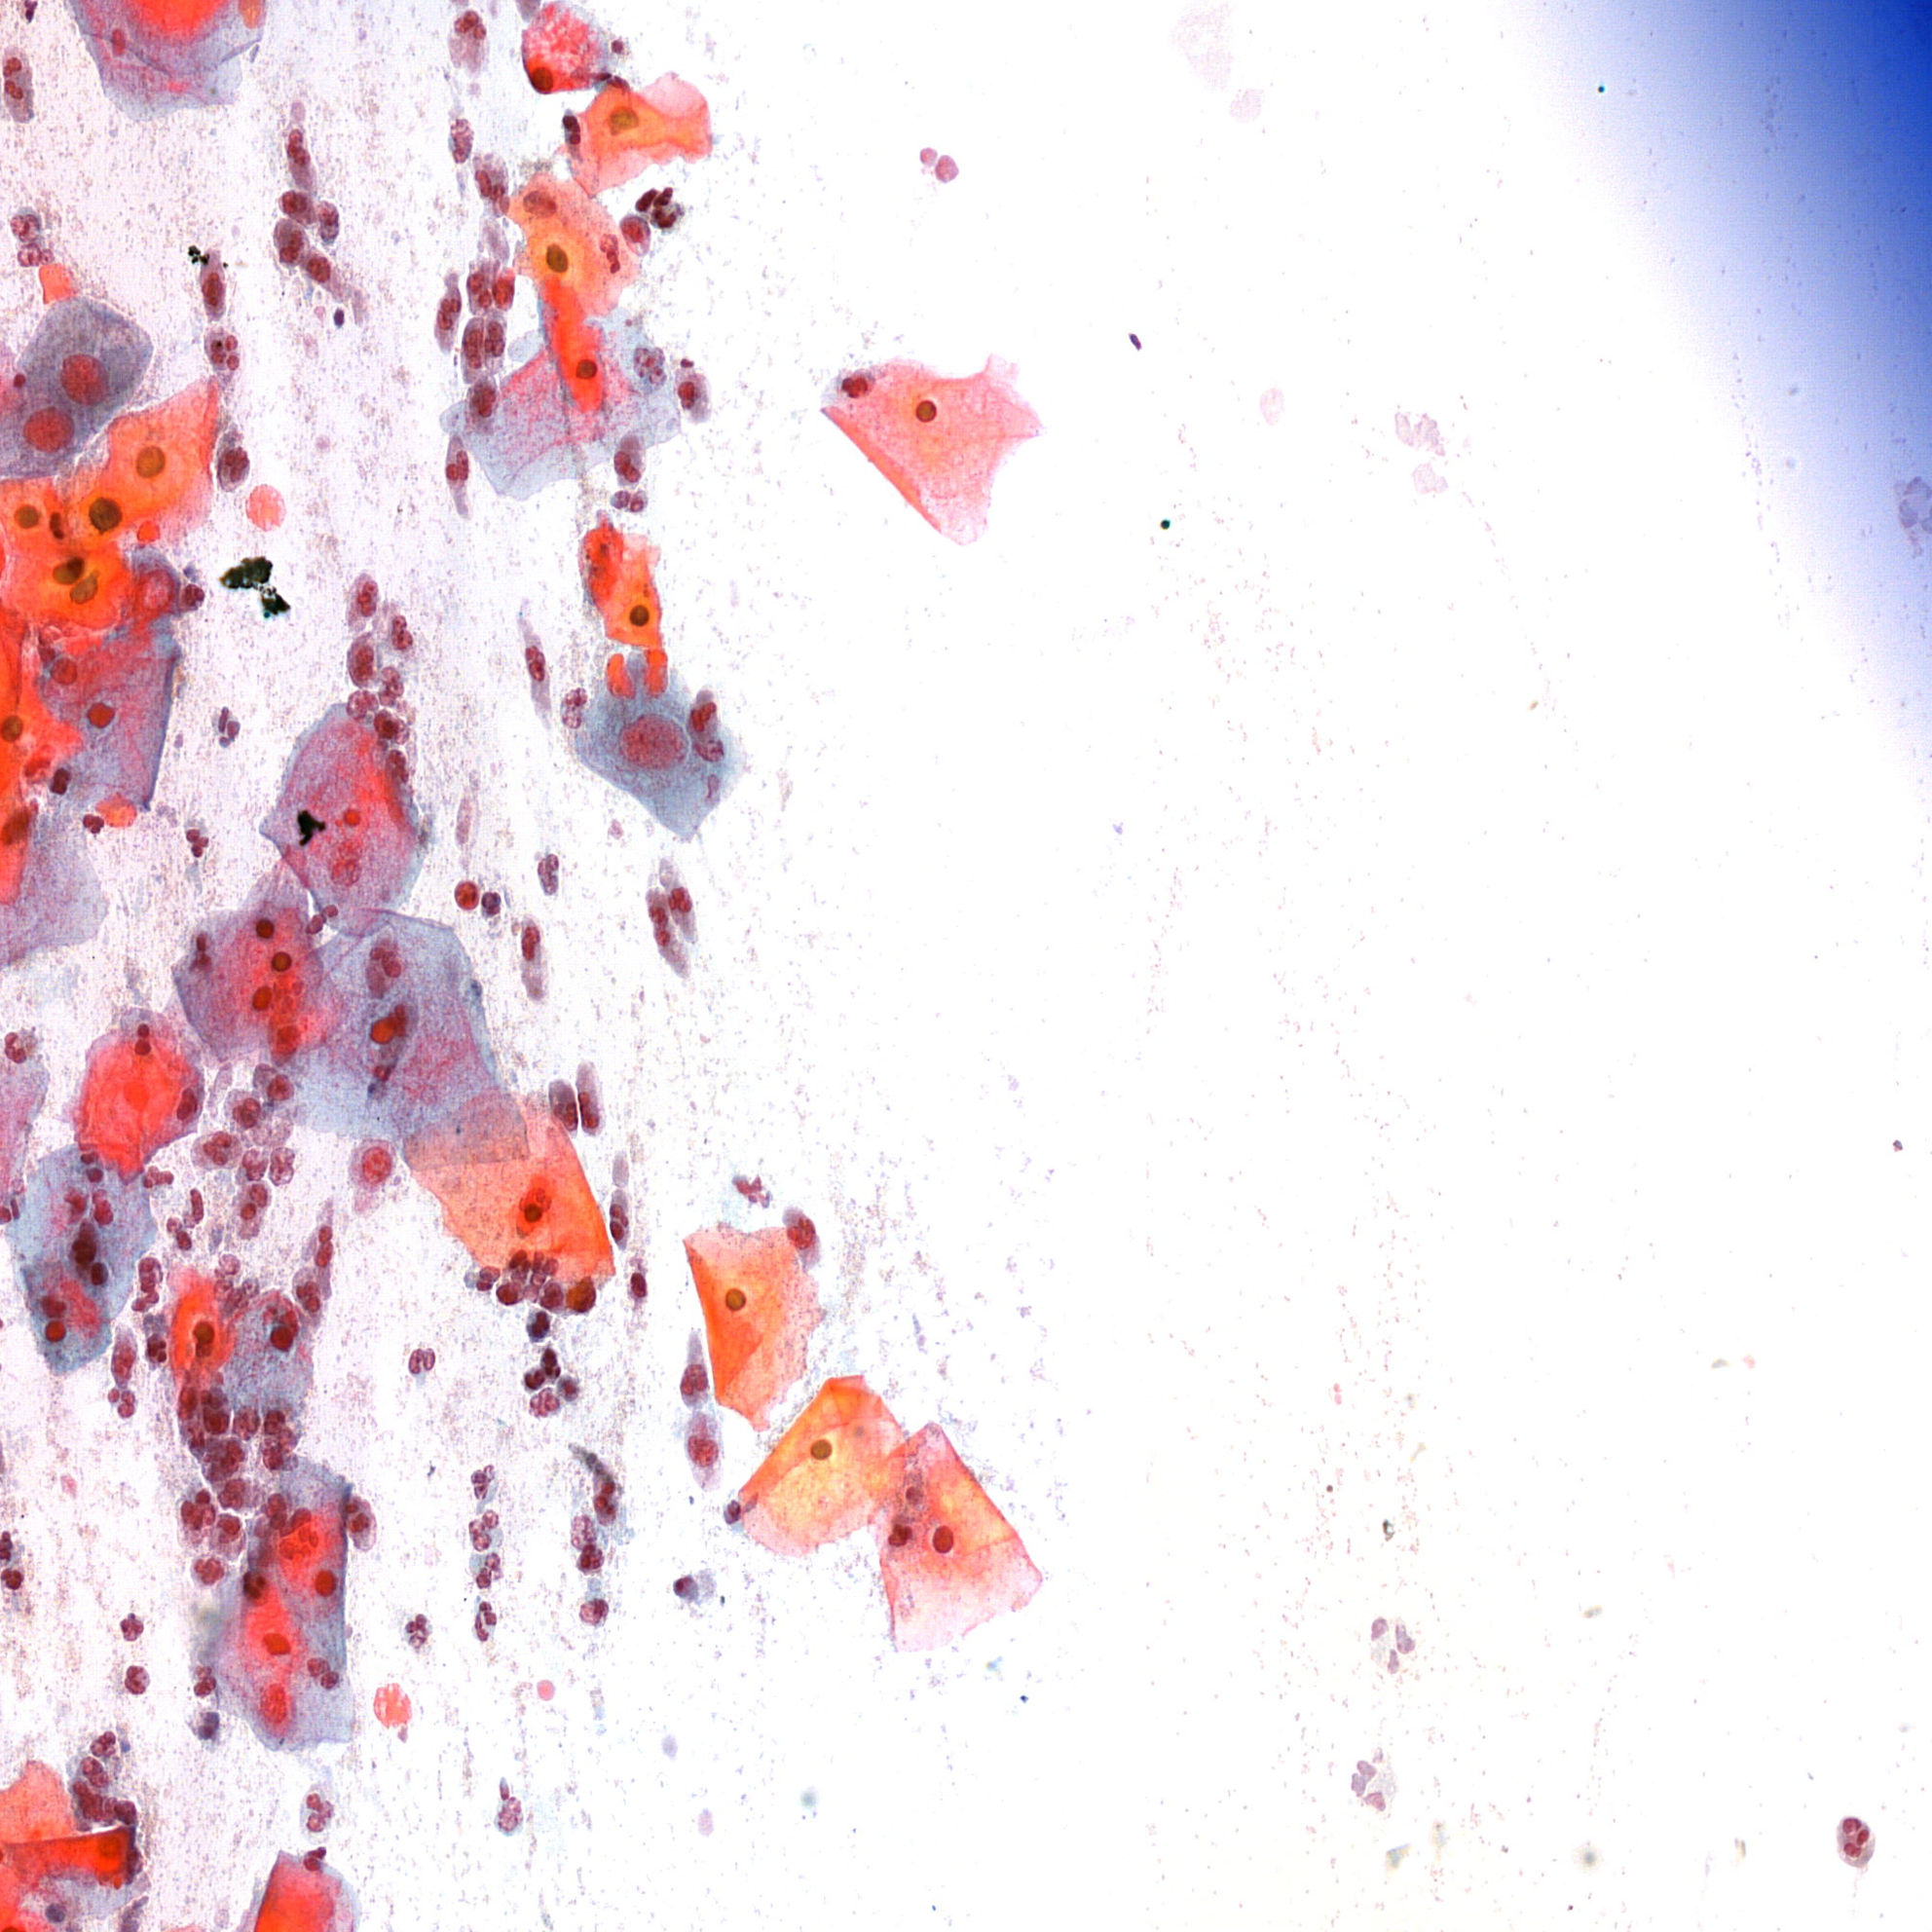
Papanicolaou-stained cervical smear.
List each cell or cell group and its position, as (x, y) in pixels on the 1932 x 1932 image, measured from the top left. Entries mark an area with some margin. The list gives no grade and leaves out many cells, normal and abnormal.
Epithelial cell abnormality: (650, 759)
Normal, NILM: (143, 21); (915, 451); (173, 506); (352, 764); (314, 987); (525, 1214); (758, 1309); (199, 1353); (279, 1613)